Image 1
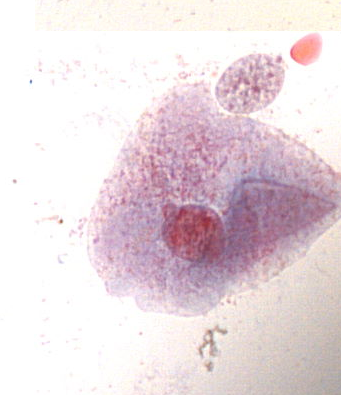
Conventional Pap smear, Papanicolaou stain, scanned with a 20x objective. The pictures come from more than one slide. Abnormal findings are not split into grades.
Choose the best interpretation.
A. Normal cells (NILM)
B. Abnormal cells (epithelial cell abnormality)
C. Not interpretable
B. Abnormal cells (epithelial cell abnormality)
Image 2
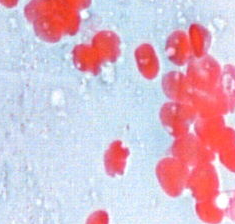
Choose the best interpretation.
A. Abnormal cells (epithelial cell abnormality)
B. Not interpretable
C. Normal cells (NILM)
B. Not interpretable